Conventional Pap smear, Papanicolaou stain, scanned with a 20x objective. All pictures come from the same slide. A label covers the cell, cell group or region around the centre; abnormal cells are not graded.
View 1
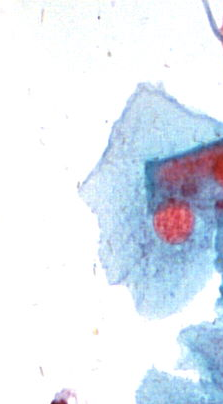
Screening result: negative for intraepithelial lesion or malignancy (NILM)
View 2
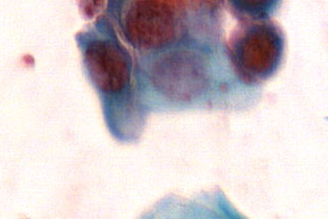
Screening result: epithelial cell abnormality
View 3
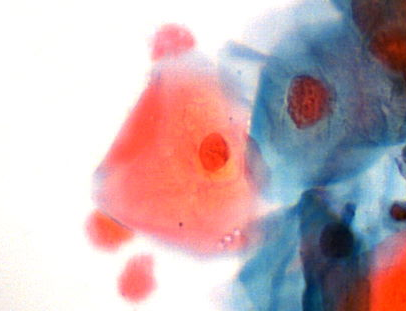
Screening result: negative for intraepithelial lesion or malignancy (NILM)
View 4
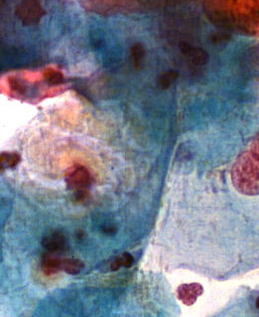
Screening result: negative for intraepithelial lesion or malignancy (NILM)